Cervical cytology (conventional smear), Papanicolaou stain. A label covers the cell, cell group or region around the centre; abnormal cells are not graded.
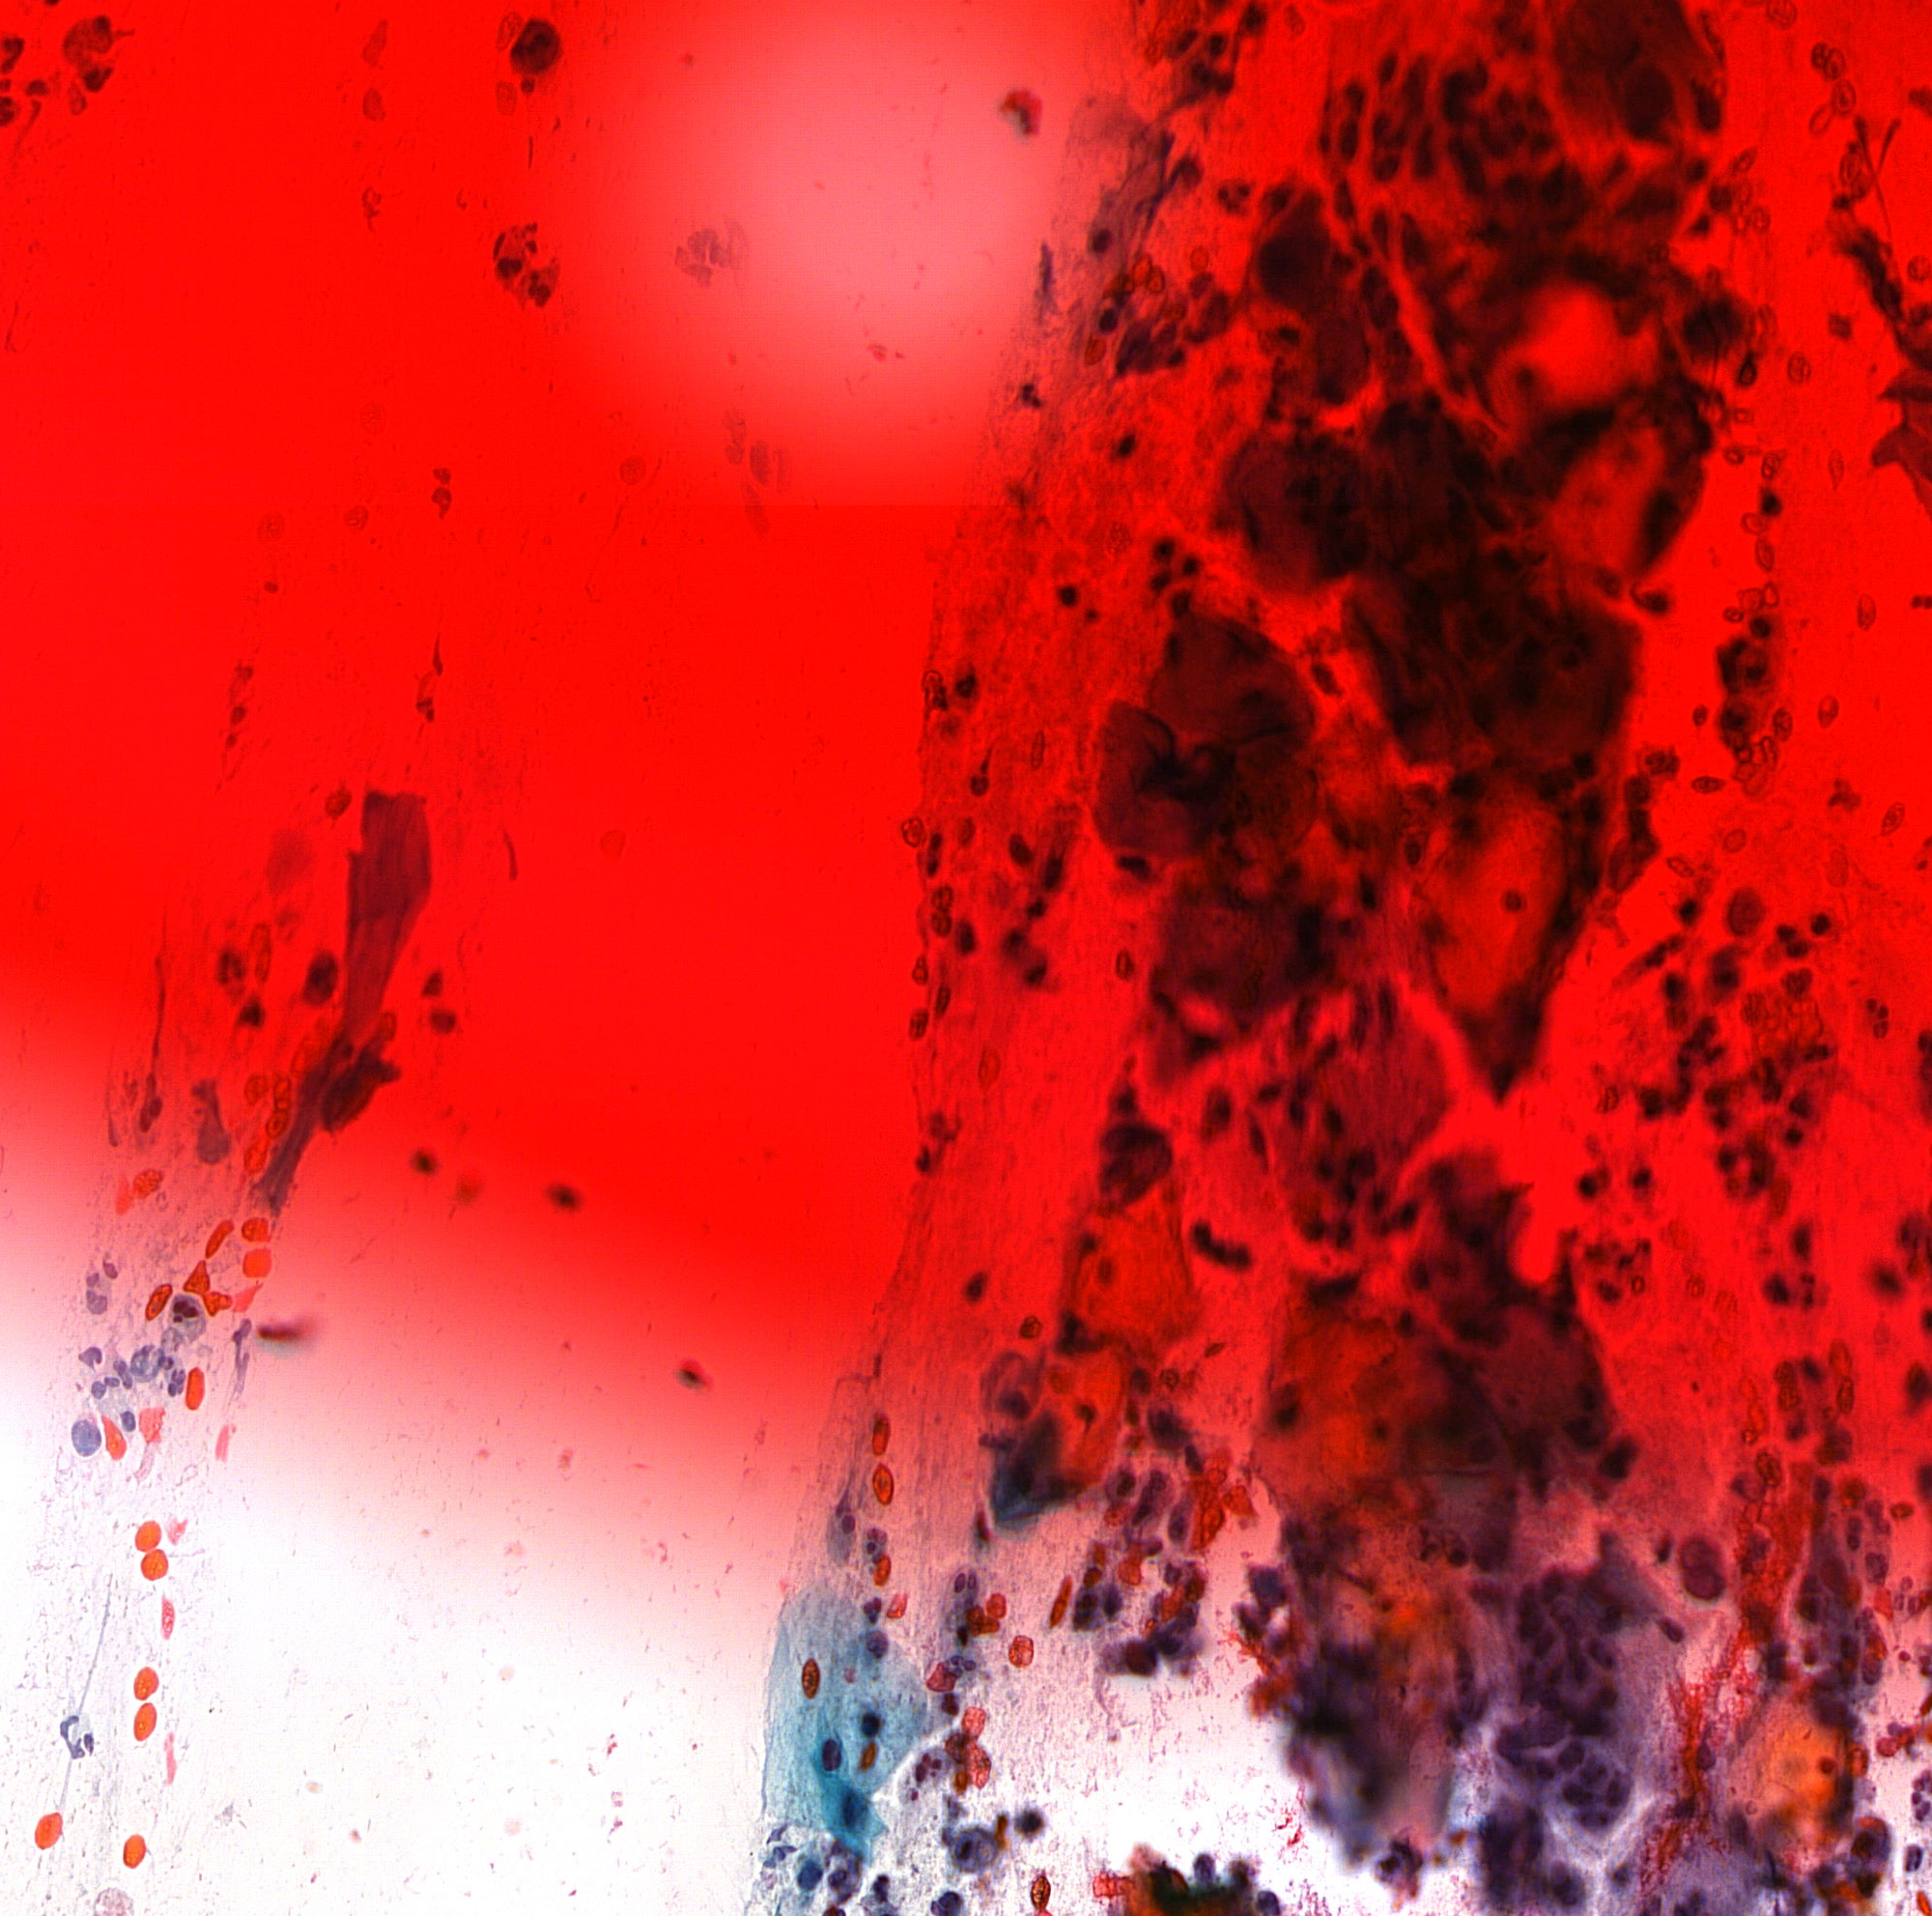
Not interpretable.